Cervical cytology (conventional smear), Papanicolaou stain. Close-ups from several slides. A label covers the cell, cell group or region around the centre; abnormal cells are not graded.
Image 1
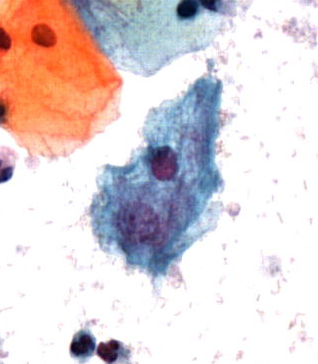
Read as normal cells (NILM).
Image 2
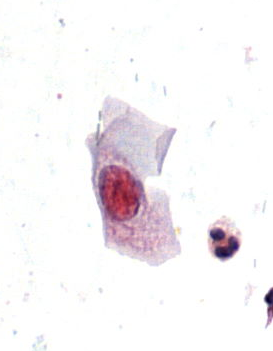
Read as abnormal epithelial cells.
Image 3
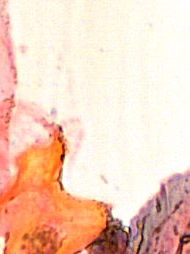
Read as not interpretable.
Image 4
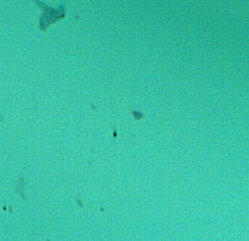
Read as not interpretable.
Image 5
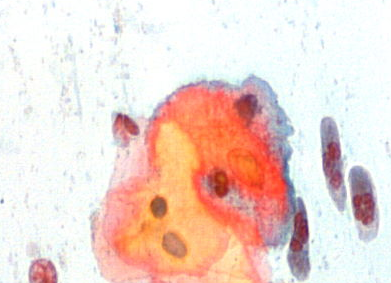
Seen here: normal cells (NILM).
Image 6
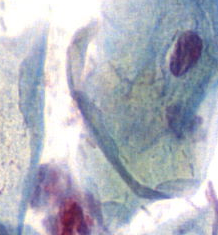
Seen here: not interpretable.